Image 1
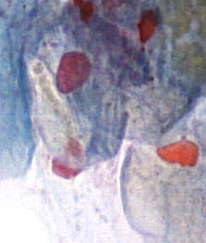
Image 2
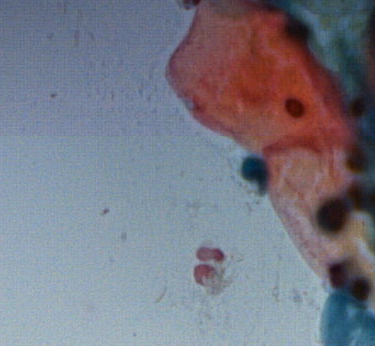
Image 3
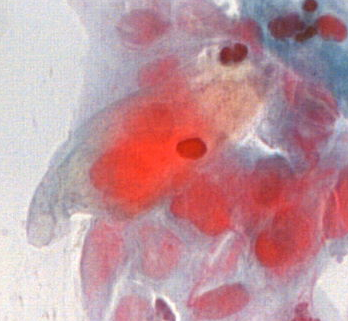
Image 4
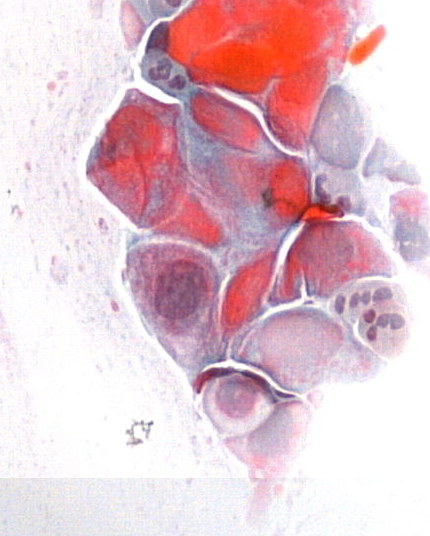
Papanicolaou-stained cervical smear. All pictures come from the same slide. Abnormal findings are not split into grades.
Image 1: negative for intraepithelial lesion or malignancy (NILM)
Image 2: negative for intraepithelial lesion or malignancy (NILM)
Image 3: abnormal cells (epithelial cell abnormality)
Image 4: abnormal cells (epithelial cell abnormality)